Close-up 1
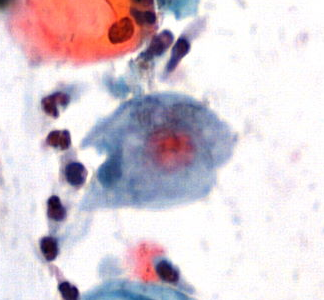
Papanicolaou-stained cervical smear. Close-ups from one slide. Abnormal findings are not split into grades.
{"screening_result": "normal cells (NILM)"}
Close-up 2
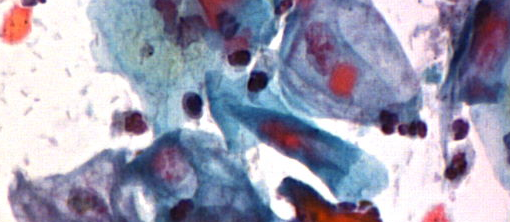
{"screening_result": "abnormal cells (epithelial cell abnormality)"}
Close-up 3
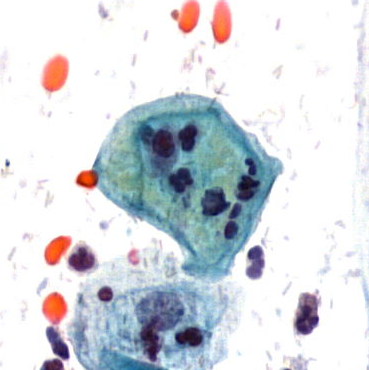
{"screening_result": "normal cells (NILM)"}
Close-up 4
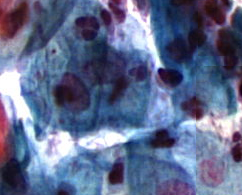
{"screening_result": "not interpretable"}
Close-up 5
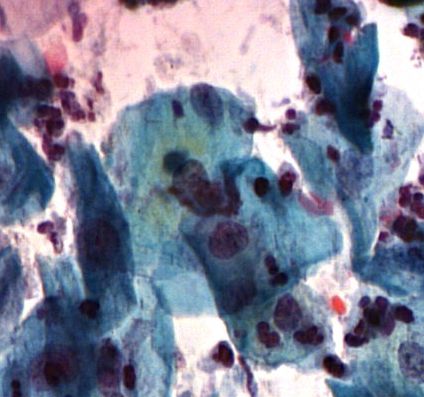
{"screening_result": "normal cells (NILM)"}
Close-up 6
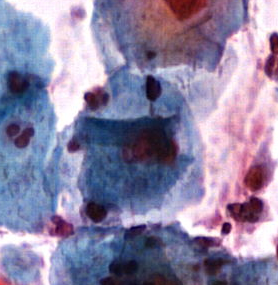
{"screening_result": "normal cells (NILM)"}
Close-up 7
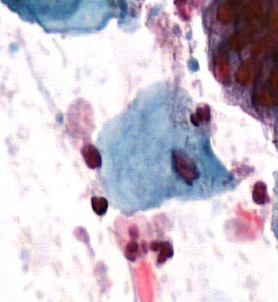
{"screening_result": "normal cells (NILM)"}
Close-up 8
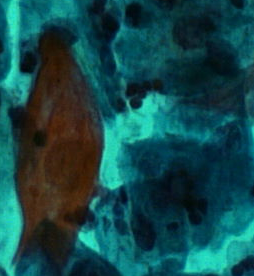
{"screening_result": "abnormal cells (epithelial cell abnormality)"}